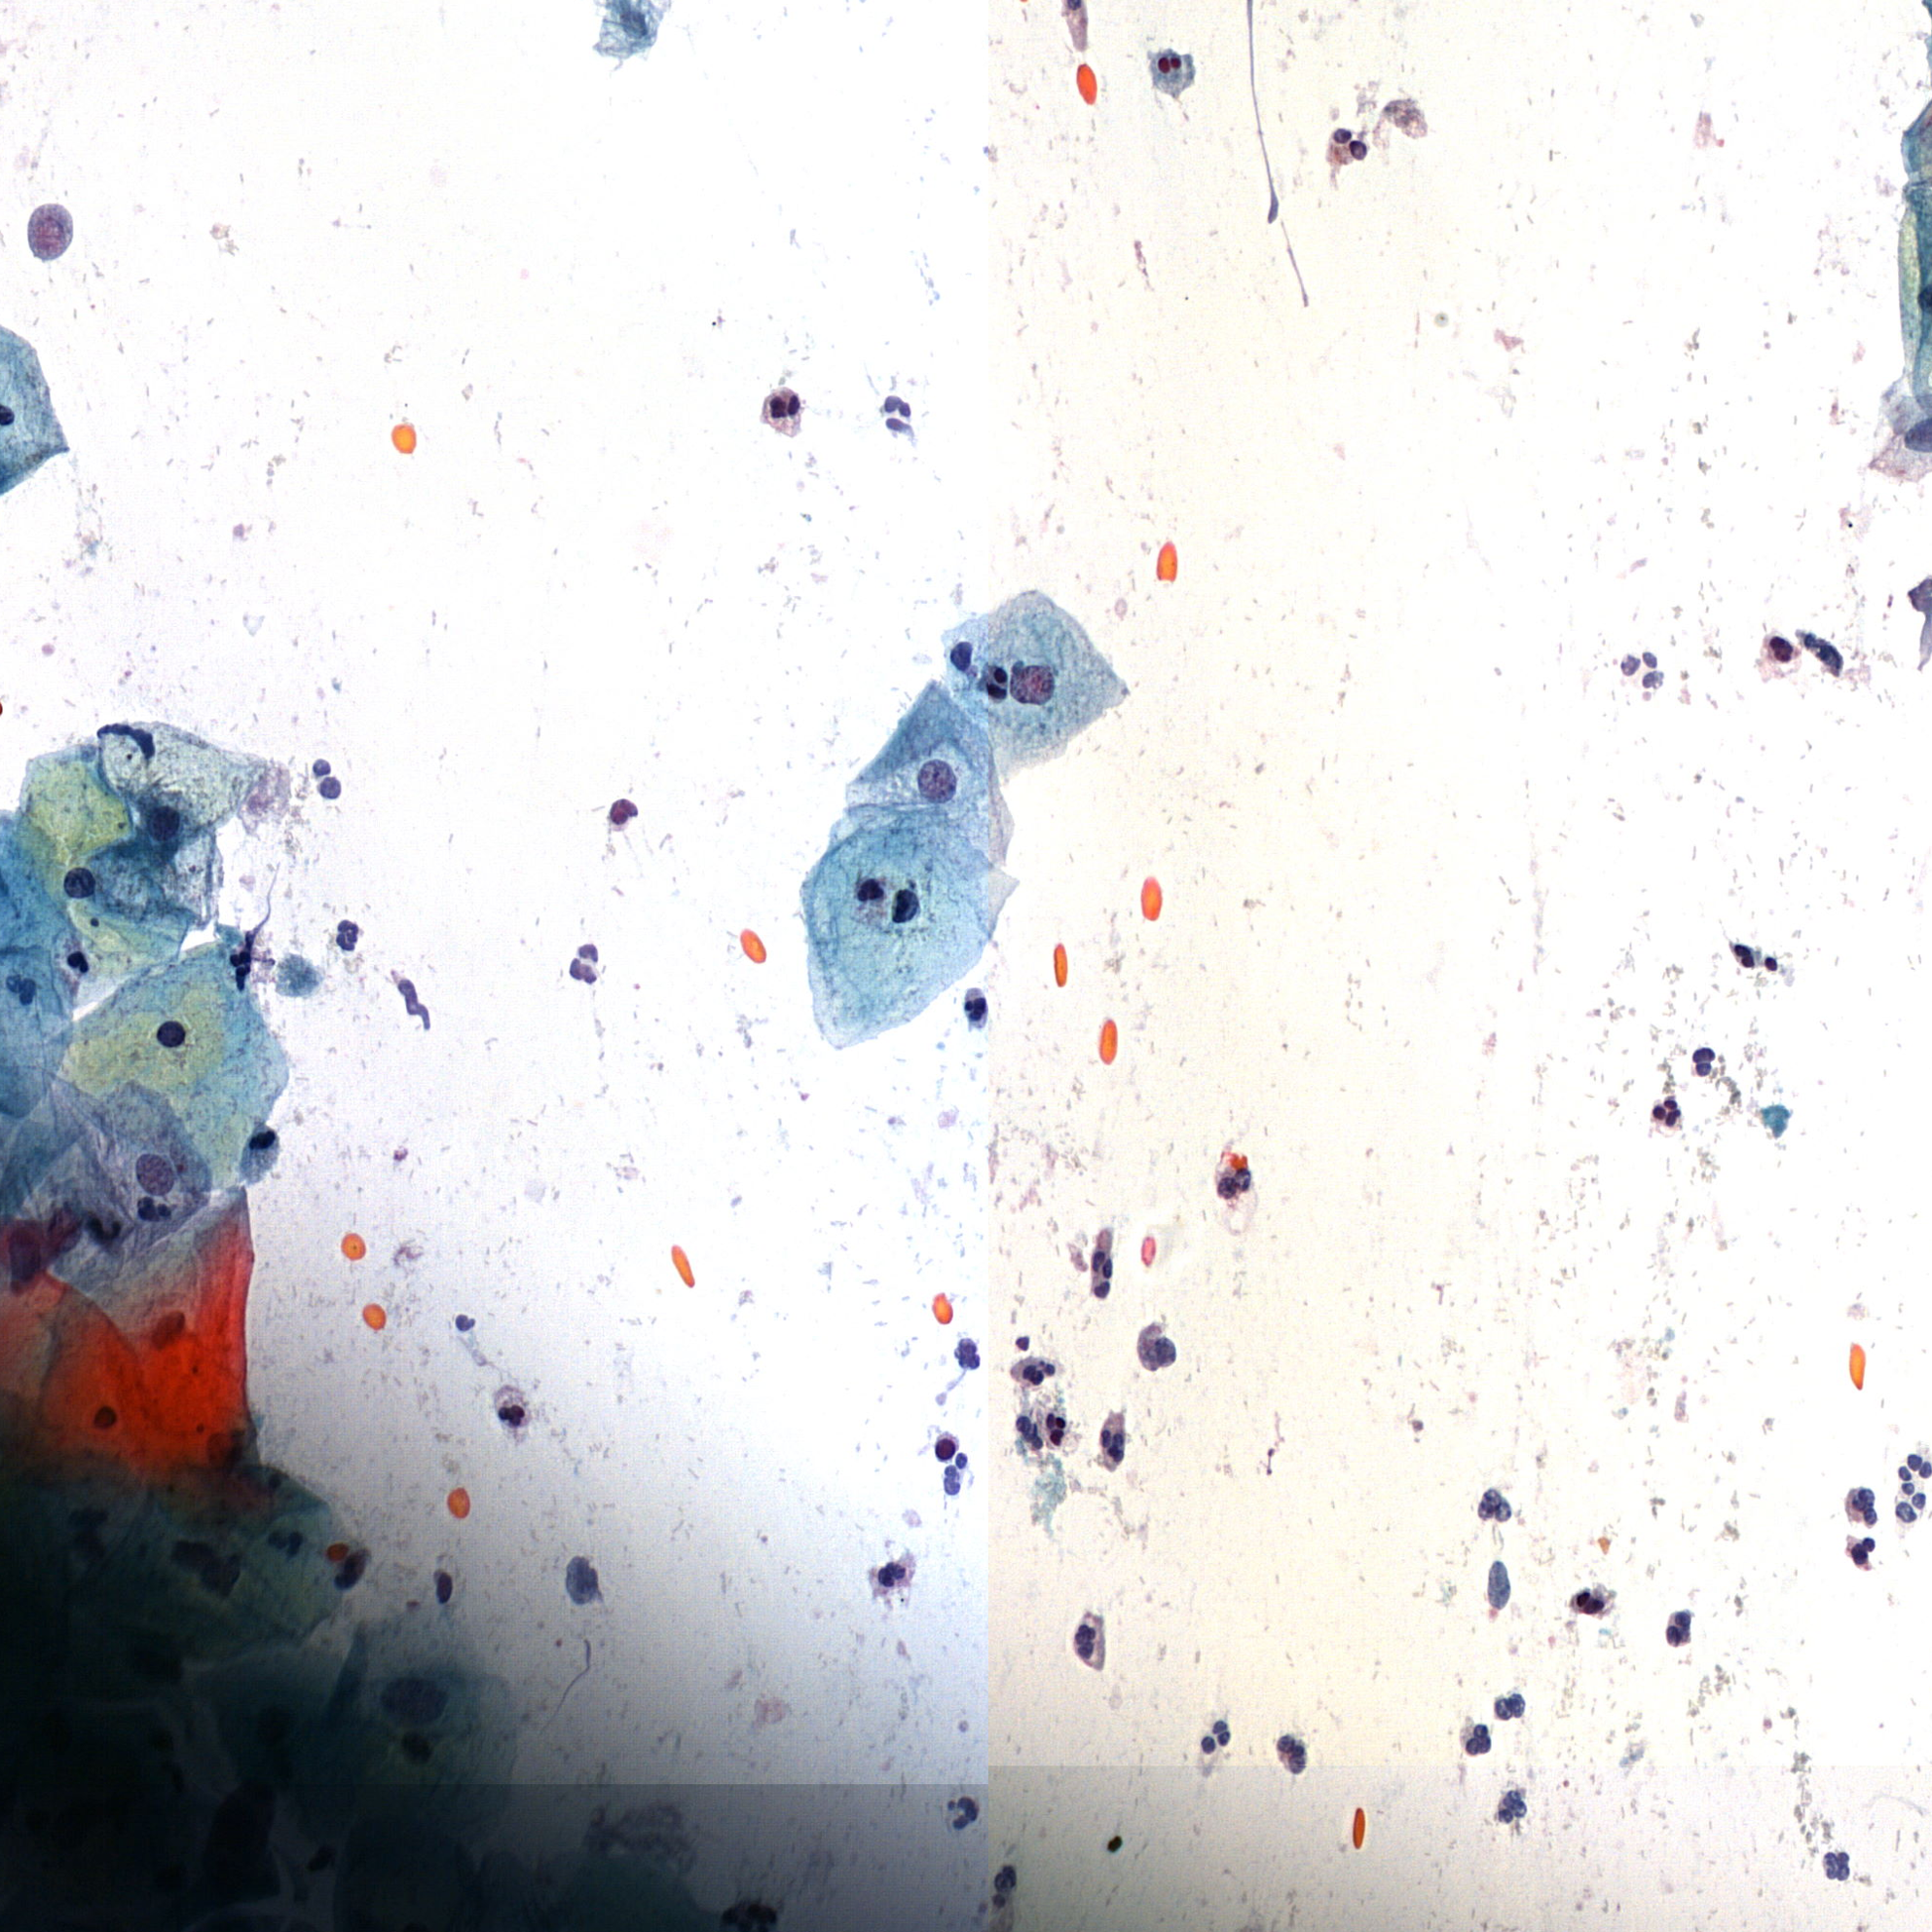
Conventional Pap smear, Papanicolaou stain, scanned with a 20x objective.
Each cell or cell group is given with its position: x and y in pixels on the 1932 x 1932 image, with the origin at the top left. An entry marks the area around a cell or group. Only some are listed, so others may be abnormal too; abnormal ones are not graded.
Abnormal cells (epithelial cell abnormality): x=189, y=1657
Normal, NILM: x=169, y=812; x=197, y=1106; x=180, y=1353